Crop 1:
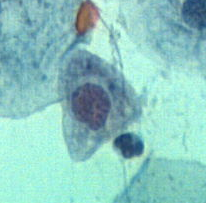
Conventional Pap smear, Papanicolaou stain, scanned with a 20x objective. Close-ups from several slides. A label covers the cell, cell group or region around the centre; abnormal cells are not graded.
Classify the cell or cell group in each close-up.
Read as epithelial cell abnormality.
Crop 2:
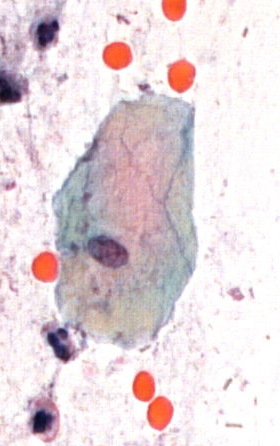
Seen here: normal, NILM.
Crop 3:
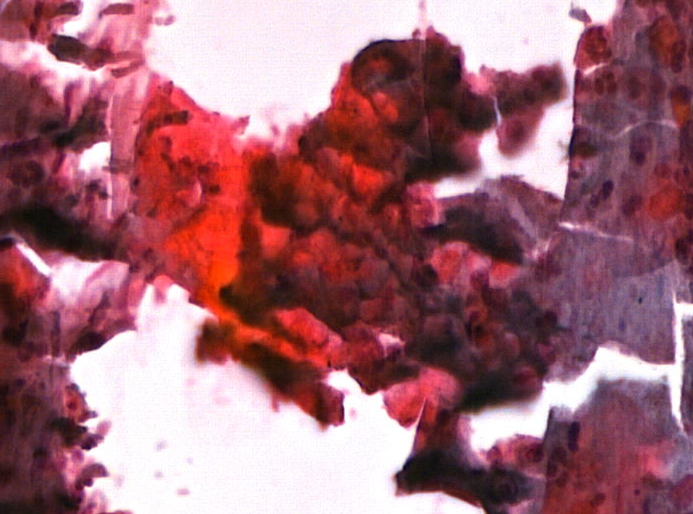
Classified as not interpretable.
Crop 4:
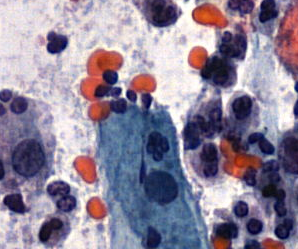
Read as normal, NILM.
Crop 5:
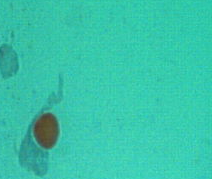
Seen here: not interpretable.